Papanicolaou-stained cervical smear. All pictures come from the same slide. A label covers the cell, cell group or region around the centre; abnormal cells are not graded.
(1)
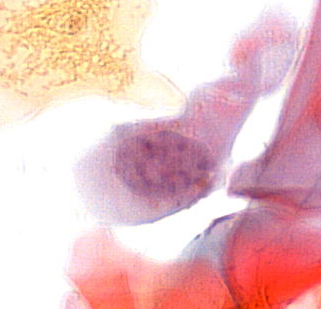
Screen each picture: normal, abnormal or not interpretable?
Seen here: epithelial cell abnormality.
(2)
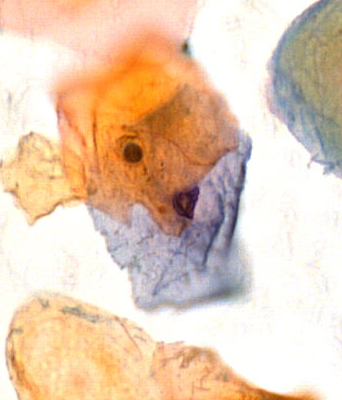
Classified as normal, NILM.
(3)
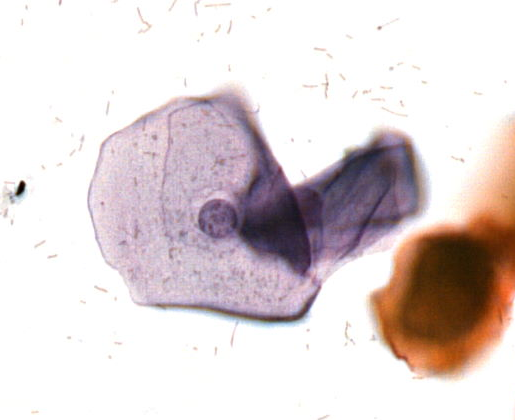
Read as normal, NILM.
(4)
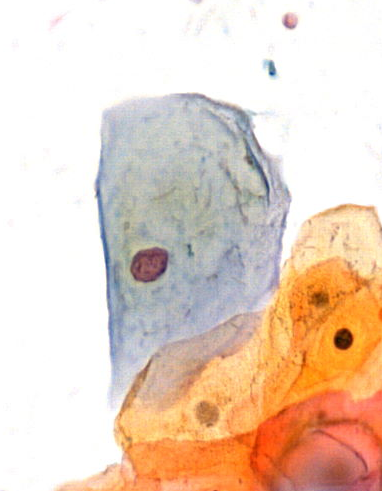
Seen here: normal, NILM.